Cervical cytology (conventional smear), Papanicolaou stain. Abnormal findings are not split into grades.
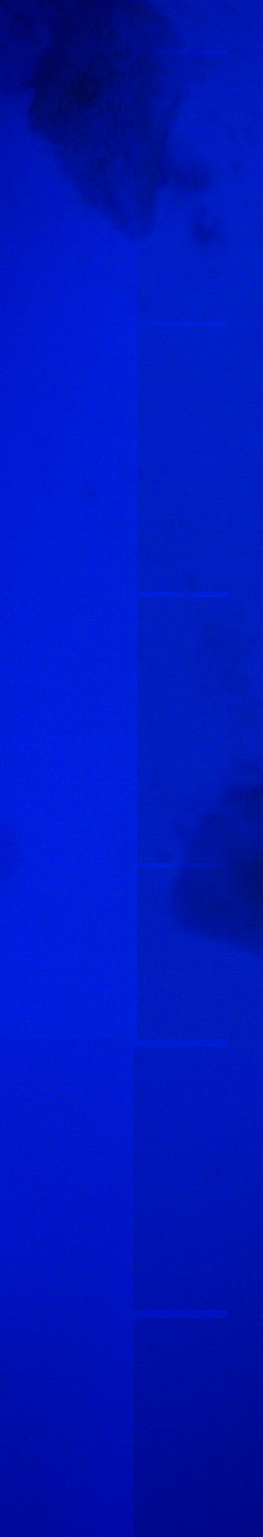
Seen here: not interpretable.